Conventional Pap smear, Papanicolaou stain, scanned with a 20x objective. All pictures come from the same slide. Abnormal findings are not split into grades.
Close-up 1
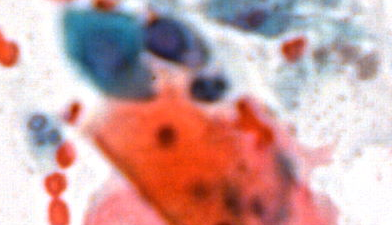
No epithelial abnormality (NILM).
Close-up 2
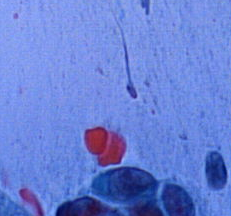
Interpretation: not interpretable.
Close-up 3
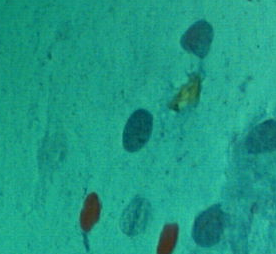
Classified as not interpretable.